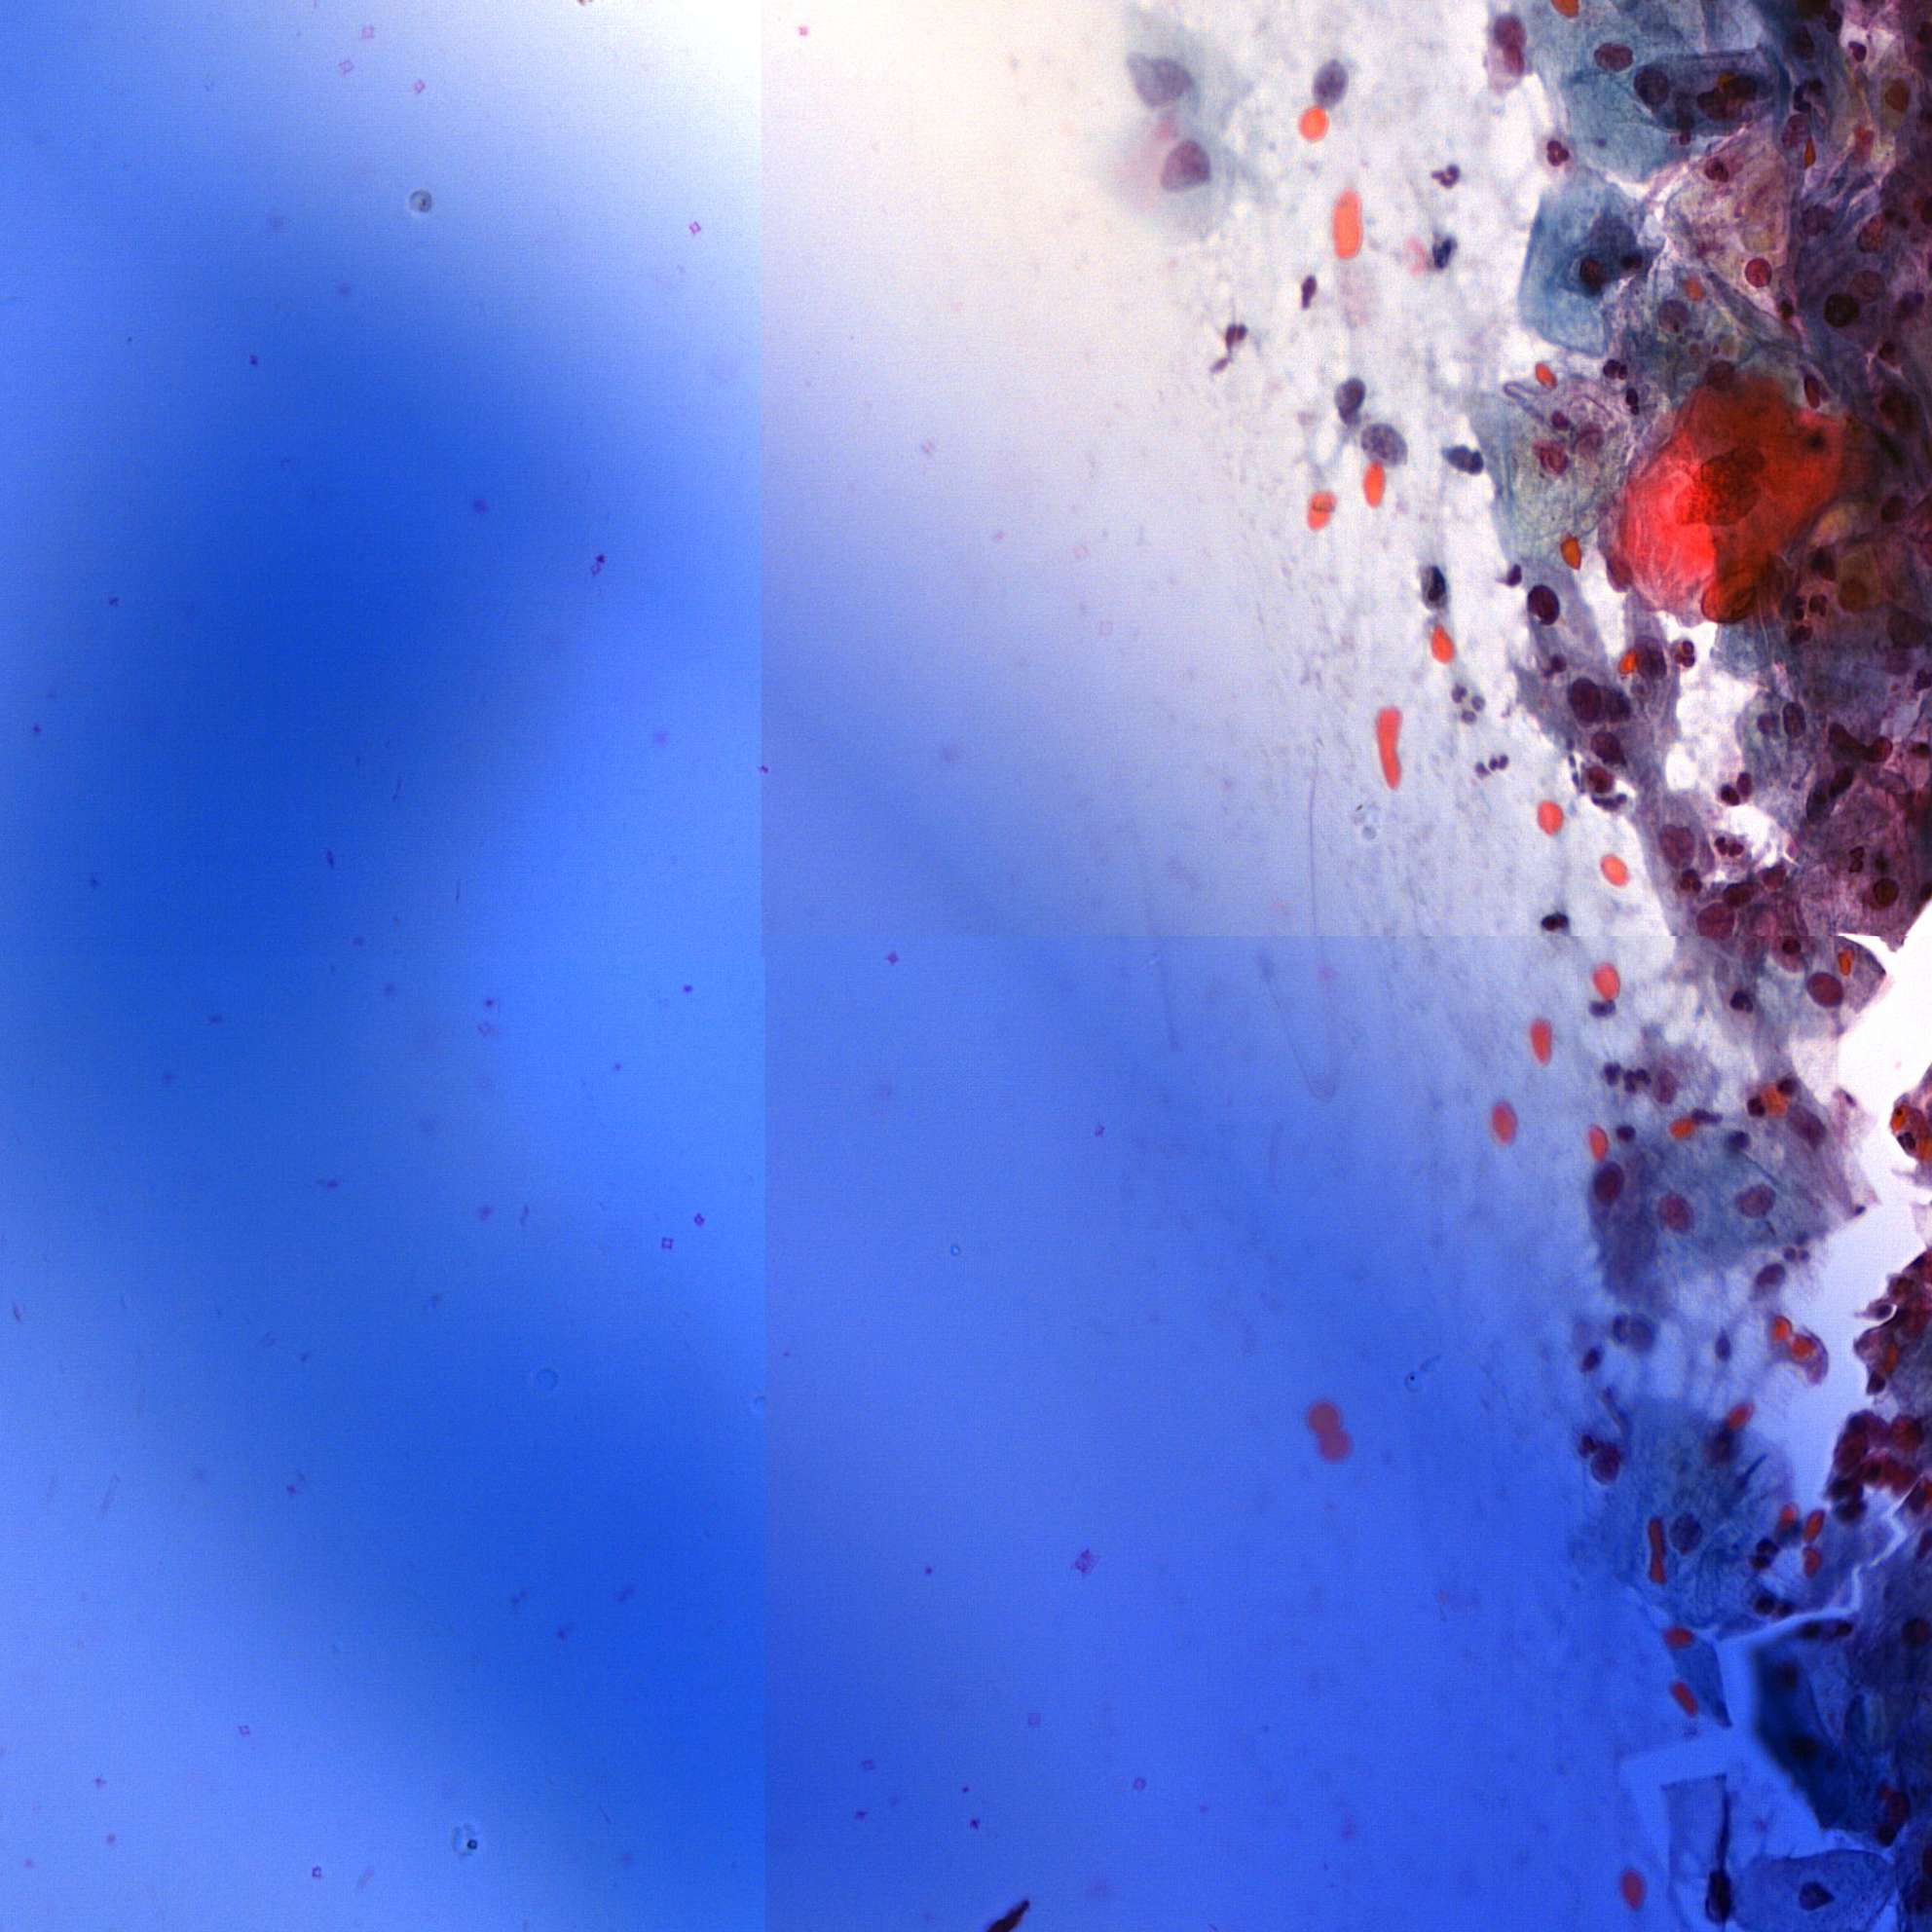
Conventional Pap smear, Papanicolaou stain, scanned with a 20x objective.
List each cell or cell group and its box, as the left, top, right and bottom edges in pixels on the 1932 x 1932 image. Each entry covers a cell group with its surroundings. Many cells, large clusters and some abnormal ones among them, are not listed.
Abnormal epithelial cells: left=1496, top=302, right=1932, bottom=715
Normal cells (NILM): left=1402, top=0, right=1825, bottom=261